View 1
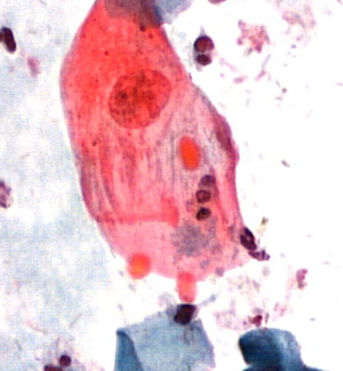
Conventional Pap smear, Papanicolaou stain, scanned with a 20x objective.
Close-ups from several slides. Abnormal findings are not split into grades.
Seen here: abnormal cells (epithelial cell abnormality).
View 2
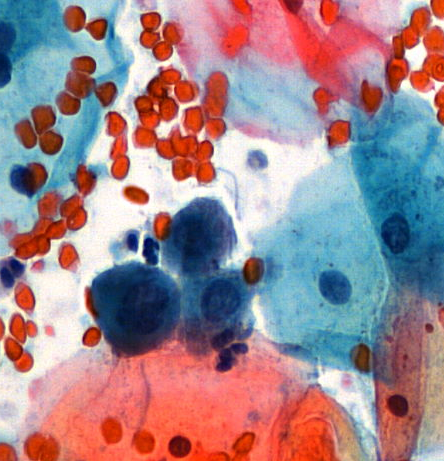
Seen here: abnormal cells (epithelial cell abnormality).
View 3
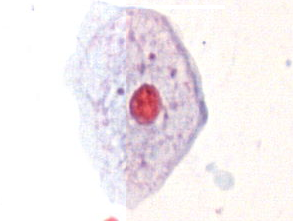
Normal, NILM.